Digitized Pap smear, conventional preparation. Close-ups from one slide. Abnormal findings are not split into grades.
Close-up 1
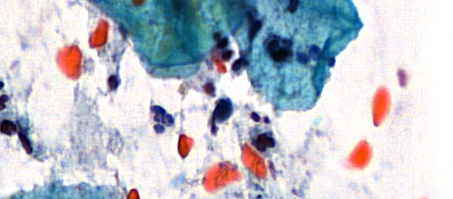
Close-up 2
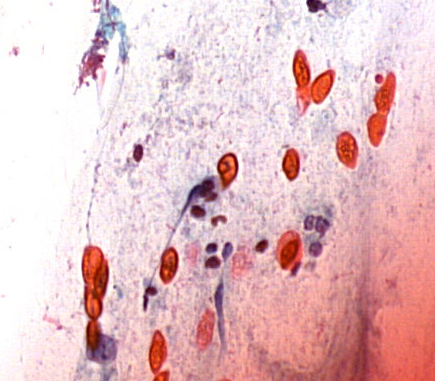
Close-up 1: not suitable for evaluation
Close-up 2: not suitable for evaluation